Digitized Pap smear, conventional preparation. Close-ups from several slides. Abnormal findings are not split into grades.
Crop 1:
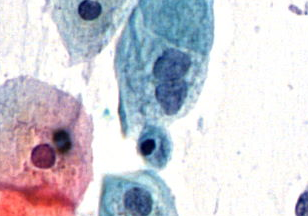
Screening result: negative for intraepithelial lesion or malignancy (NILM)
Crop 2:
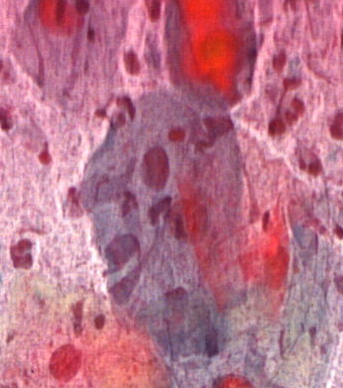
Screening result: negative for intraepithelial lesion or malignancy (NILM)
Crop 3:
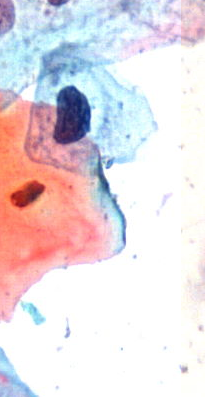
Screening result: epithelial cell abnormality
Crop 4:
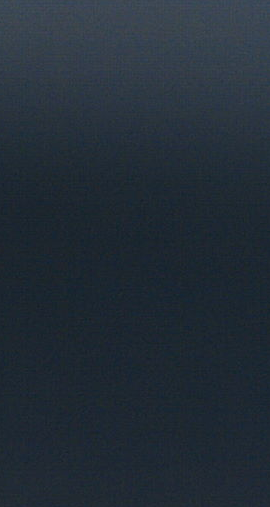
Screening result: not suitable for evaluation
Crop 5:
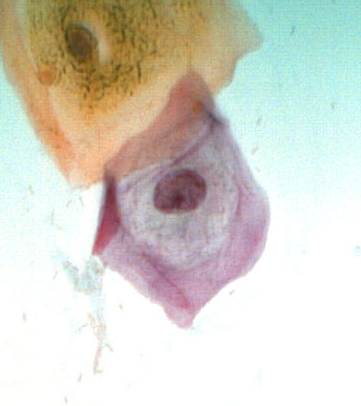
Screening result: negative for intraepithelial lesion or malignancy (NILM)
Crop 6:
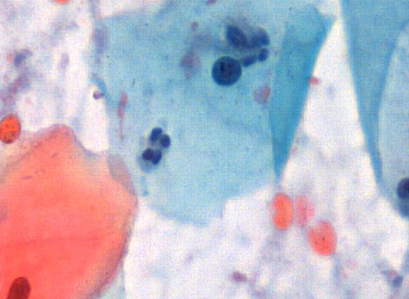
Screening result: negative for intraepithelial lesion or malignancy (NILM)
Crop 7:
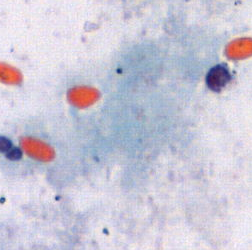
Screening result: not suitable for evaluation
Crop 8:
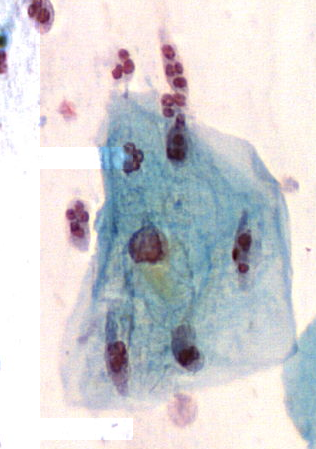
Screening result: negative for intraepithelial lesion or malignancy (NILM)